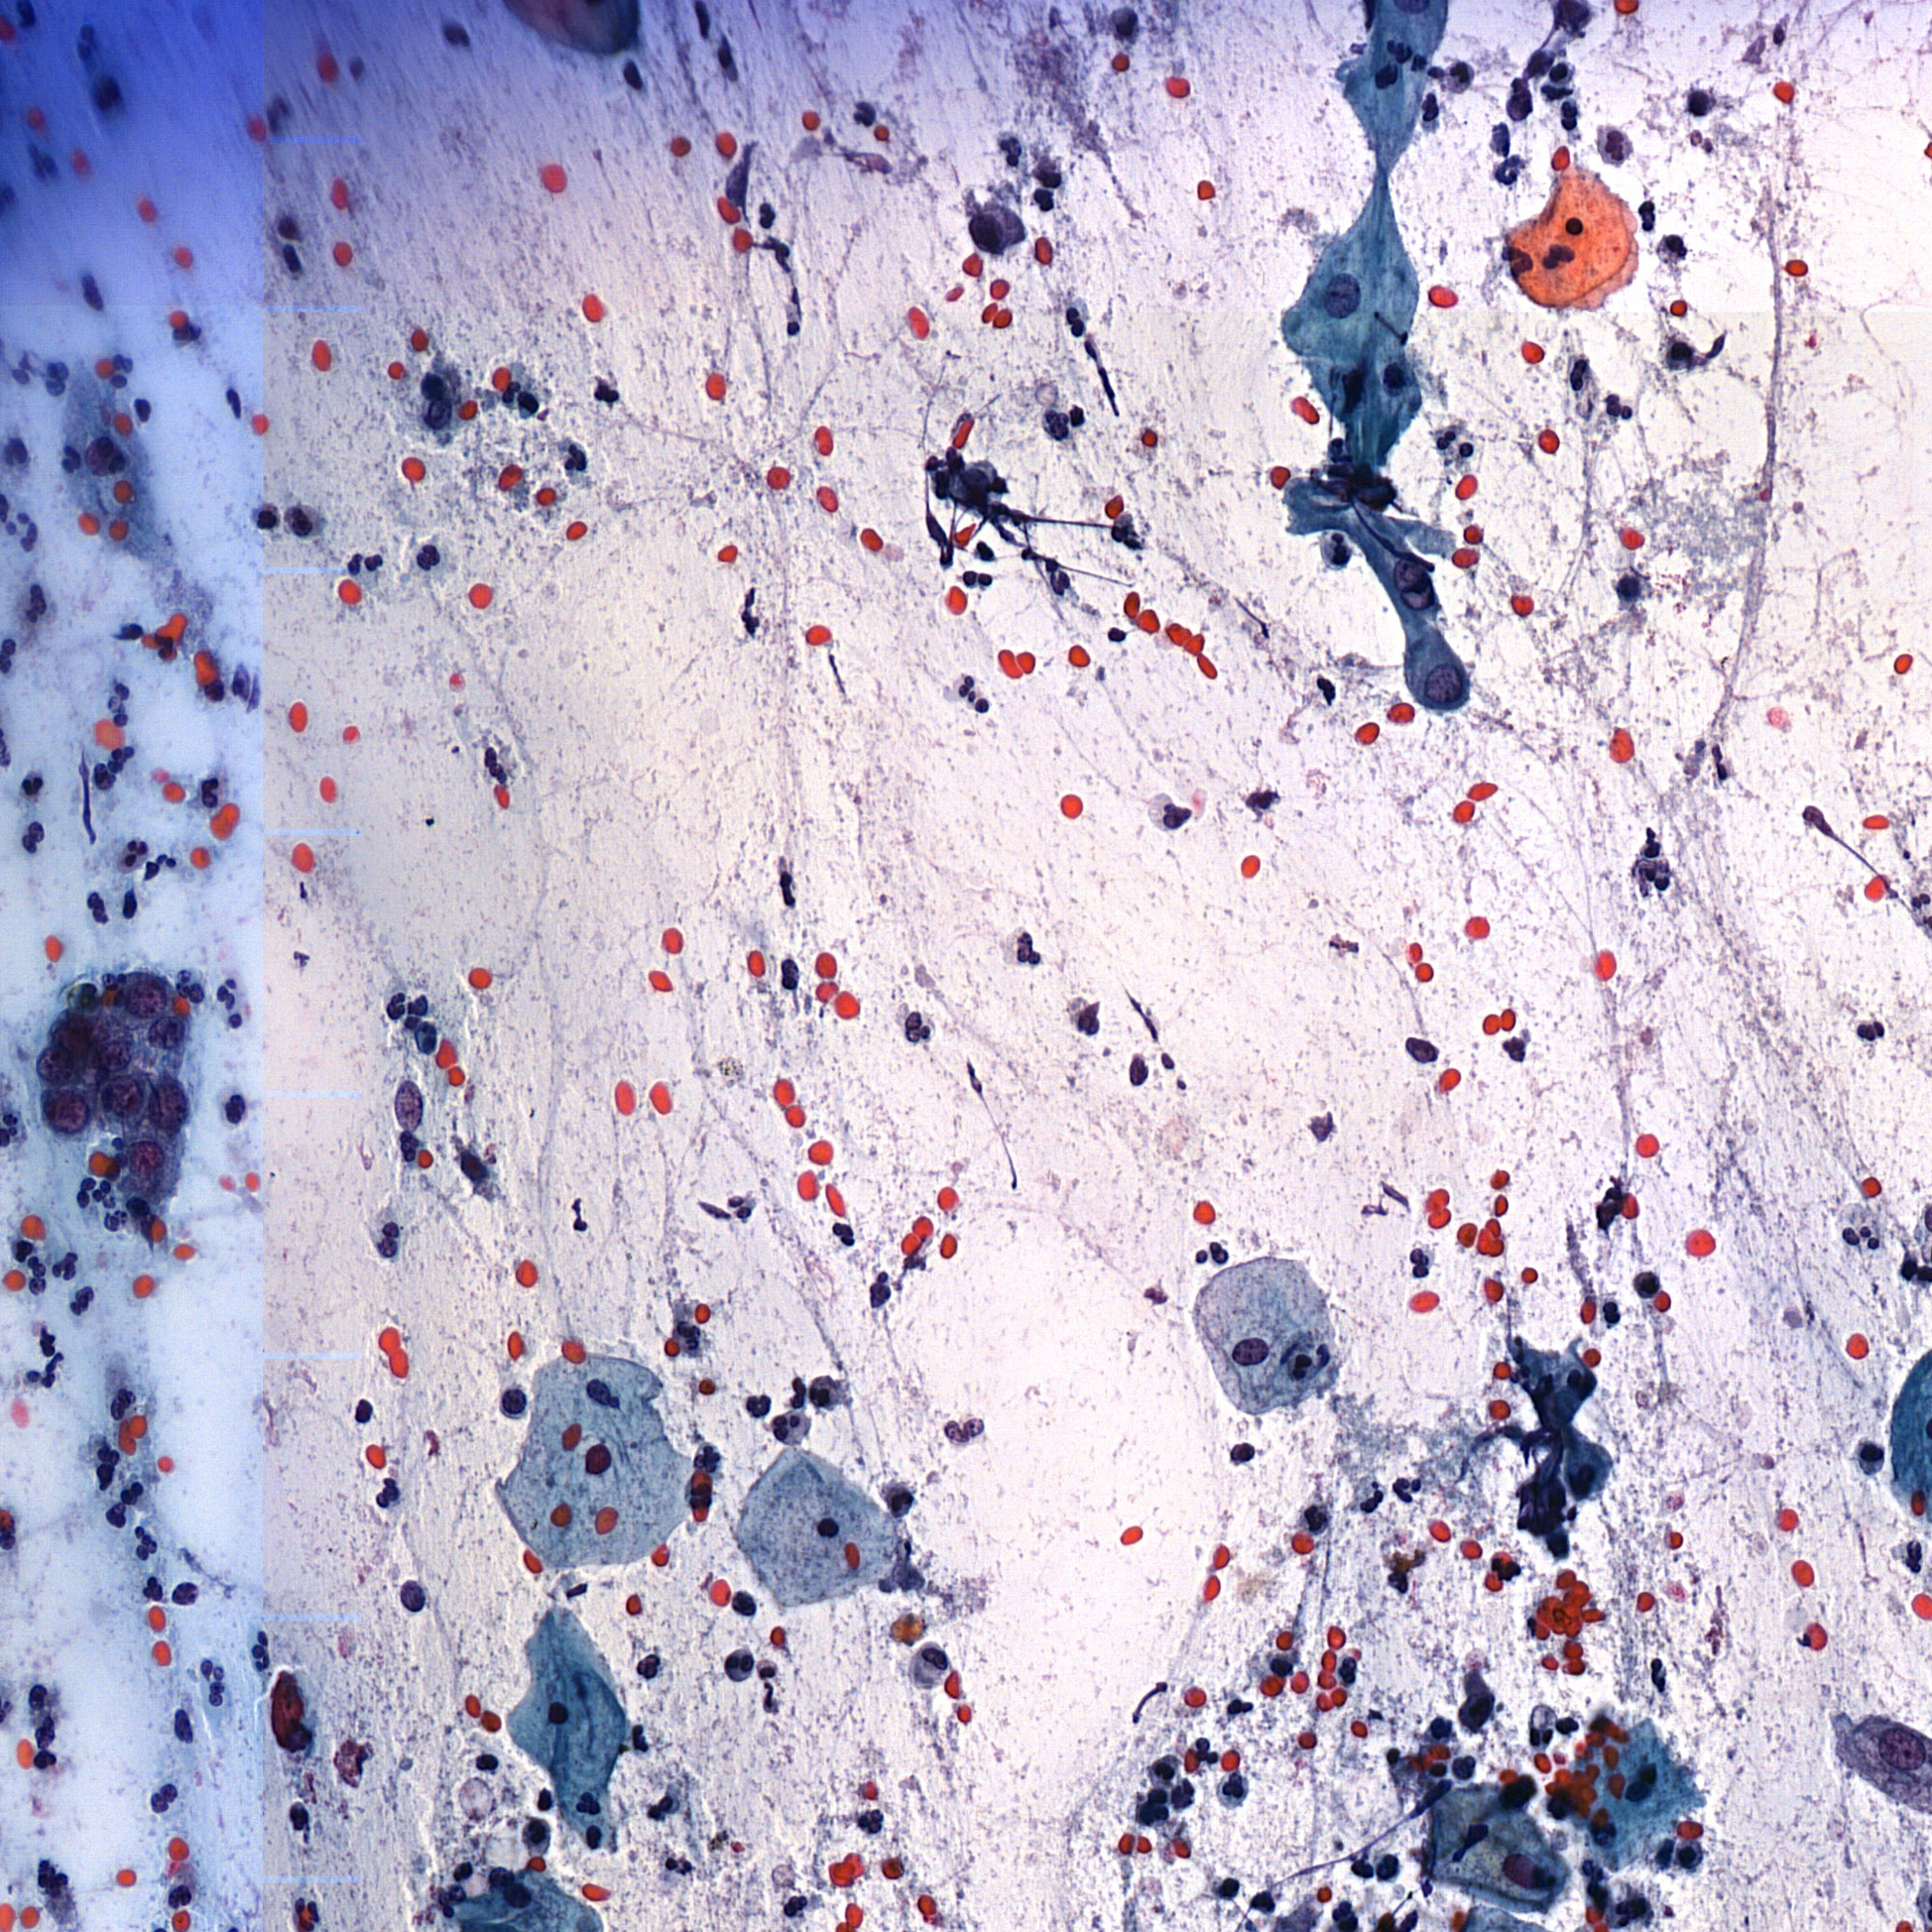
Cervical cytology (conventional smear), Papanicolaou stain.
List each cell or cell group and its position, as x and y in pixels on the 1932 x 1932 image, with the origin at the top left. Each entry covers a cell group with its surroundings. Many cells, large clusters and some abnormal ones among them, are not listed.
Not interpretable at x=26, y=45
Normal cells (NILM) at x=1393, y=79
Not interpretable at x=746, y=91
Not interpretable at x=375, y=232
Normal cells (NILM) at x=1569, y=241
Not interpretable at x=236, y=310
Not interpretable at x=357, y=319
Normal cells (NILM) at x=1356, y=331
Normal cells (NILM) at x=1269, y=1340
Not interpretable at x=1913, y=1435
Normal cells (NILM) at x=598, y=1461
Normal cells (NILM) at x=818, y=1533
Normal cells (NILM) at x=569, y=1706